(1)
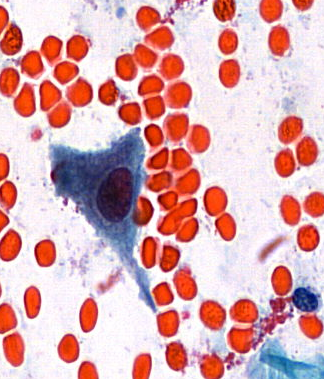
Conventional Pap smear, Papanicolaou stain, scanned with a 20x objective.
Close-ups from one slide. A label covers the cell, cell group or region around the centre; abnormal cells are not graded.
Classified as abnormal cells (epithelial cell abnormality).
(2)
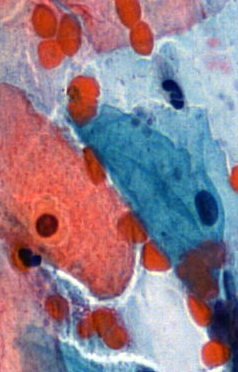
Negative for intraepithelial lesion or malignancy (NILM).
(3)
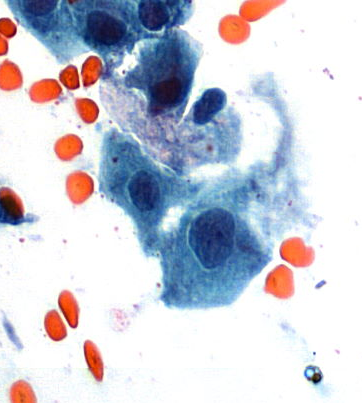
Abnormal cells (epithelial cell abnormality).
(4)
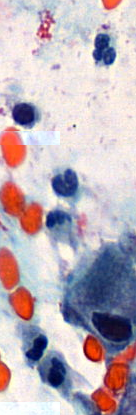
Read as abnormal cells (epithelial cell abnormality).
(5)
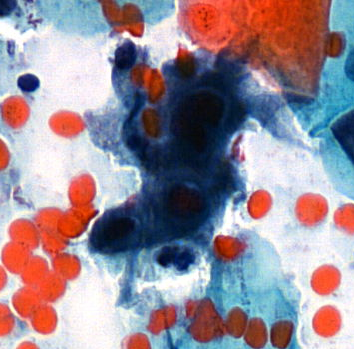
Seen here: abnormal cells (epithelial cell abnormality).